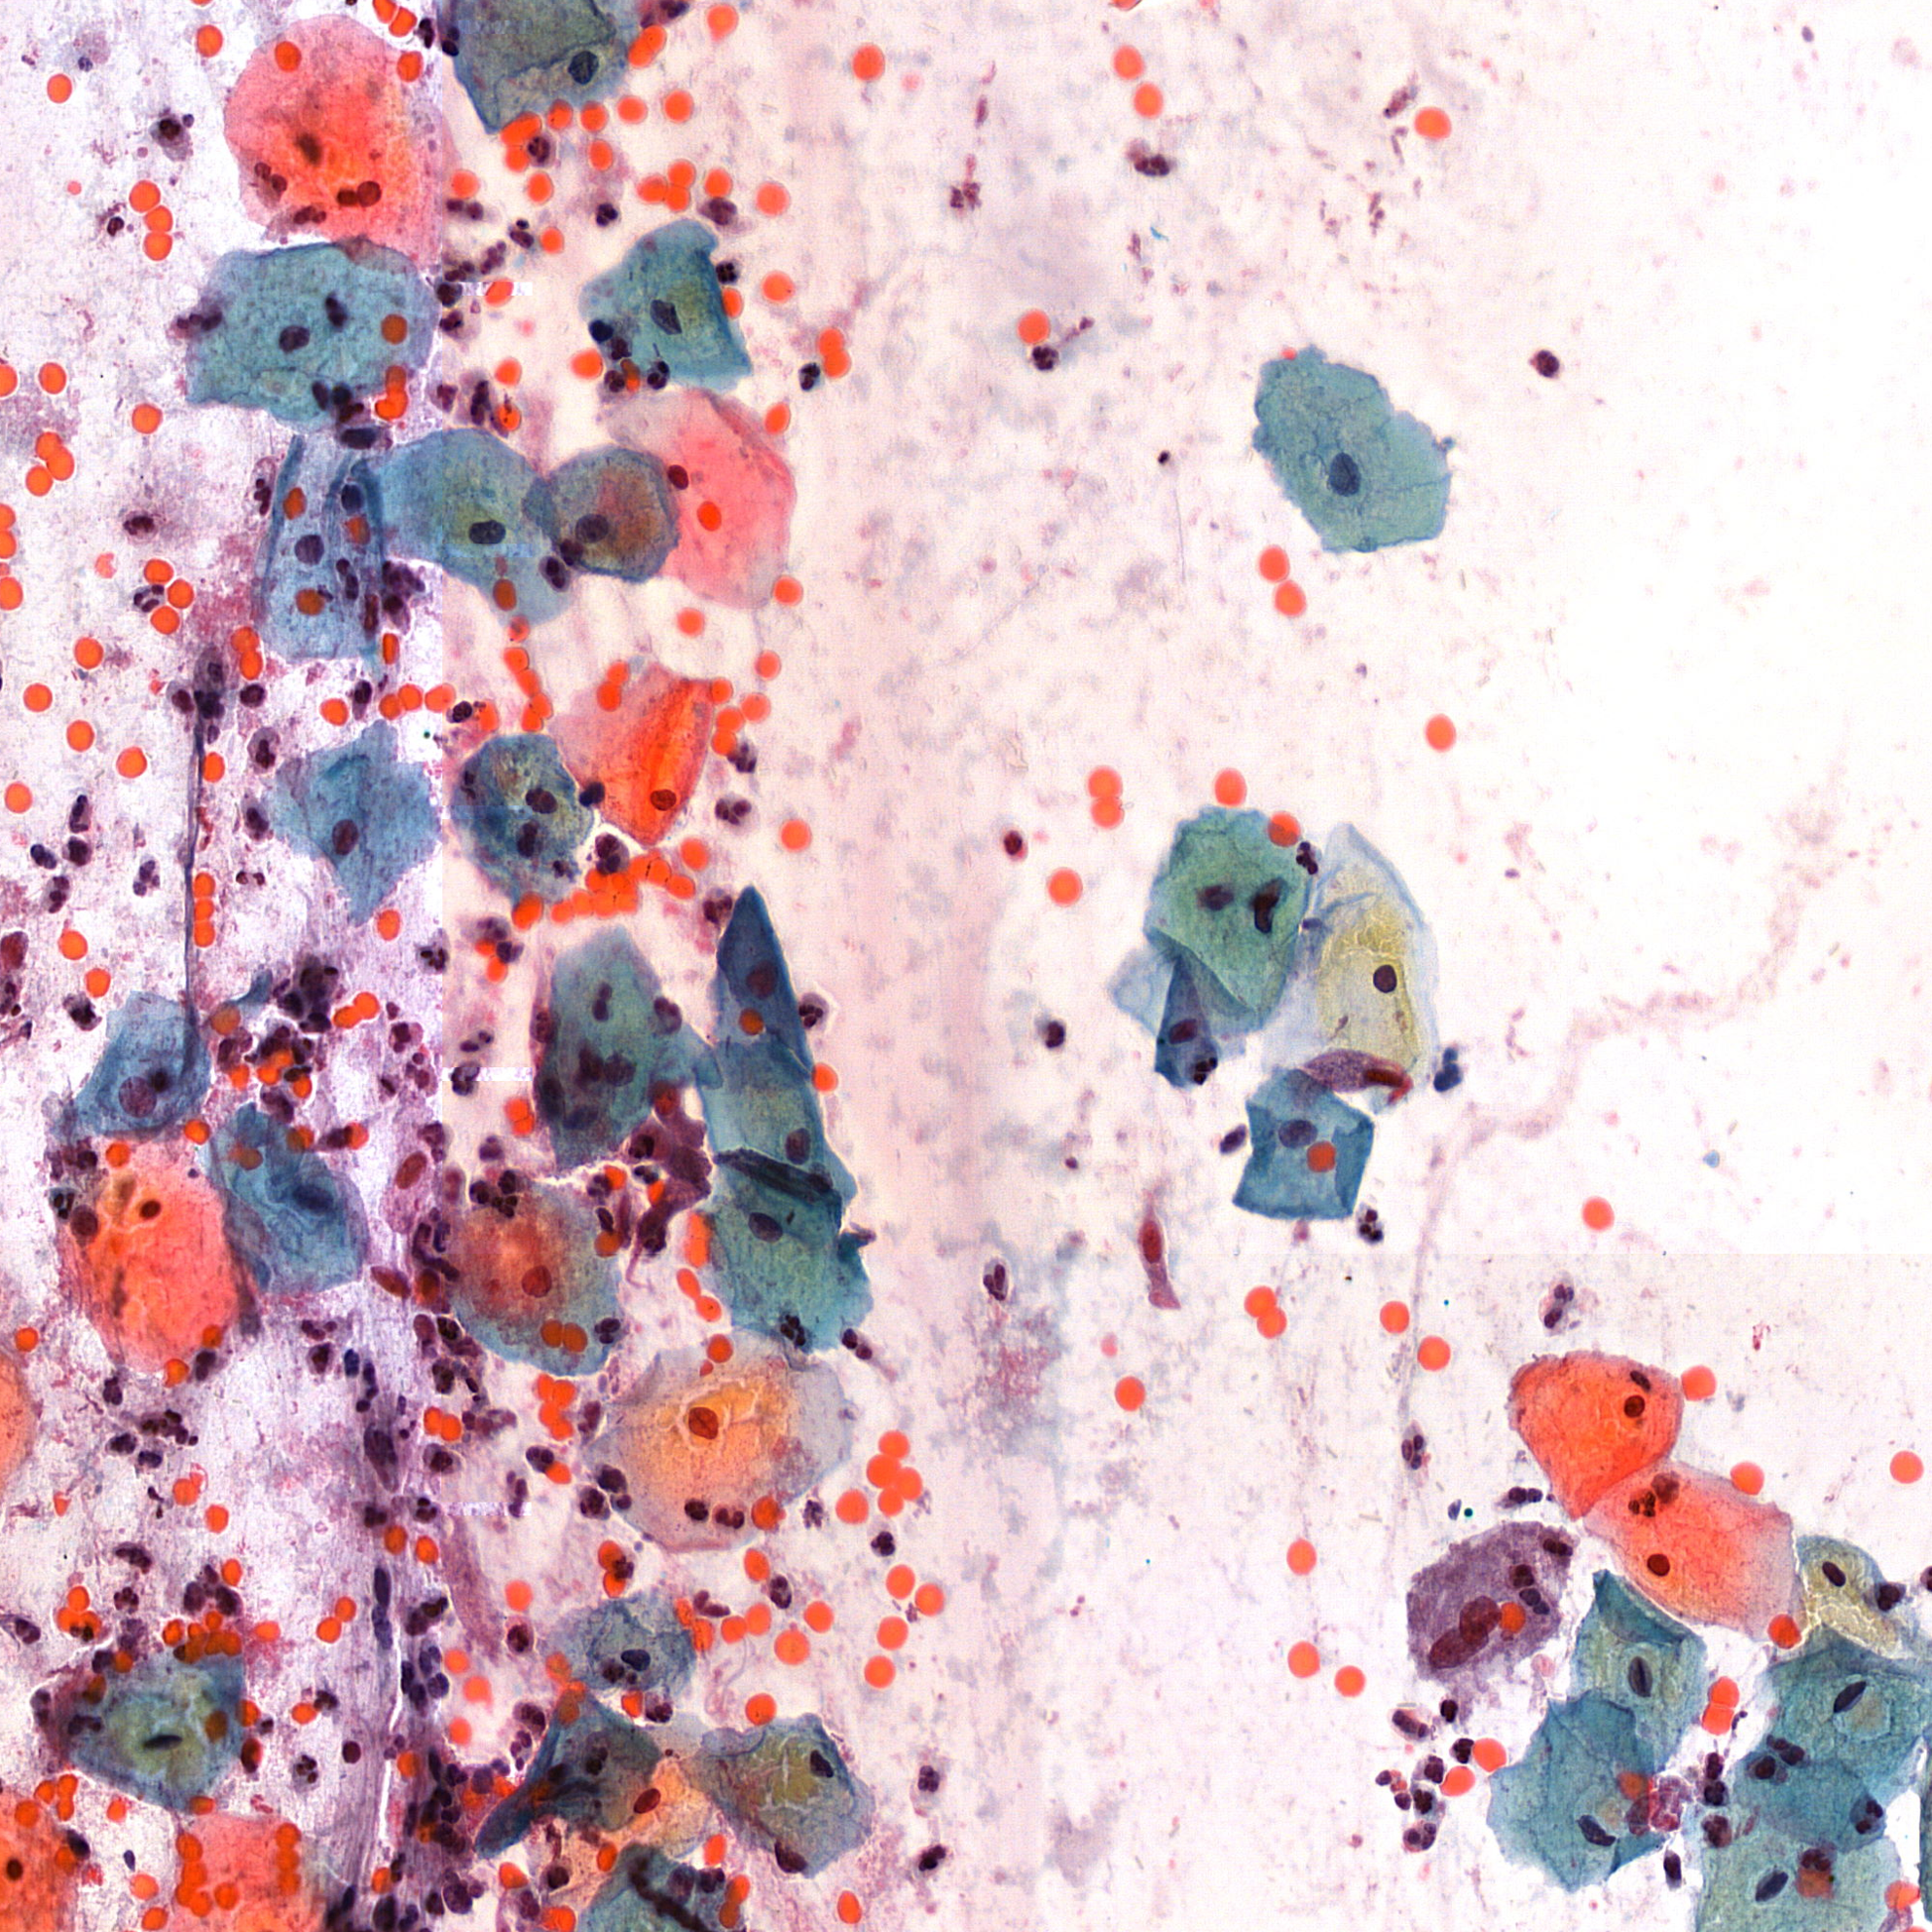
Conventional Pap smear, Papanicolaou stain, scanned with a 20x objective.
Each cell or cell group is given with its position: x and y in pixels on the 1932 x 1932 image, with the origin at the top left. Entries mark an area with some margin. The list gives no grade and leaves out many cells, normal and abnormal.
- x=1349, y=453: normal cells (NILM)
- x=352, y=827: normal cells (NILM)
- x=1282, y=942: normal cells (NILM)
- x=133, y=1060: normal cells (NILM)
- x=1298, y=1147: normal cells (NILM)
- x=311, y=1205: normal cells (NILM)
- x=552, y=1641: normal cells (NILM)
- x=1586, y=1766: normal cells (NILM)